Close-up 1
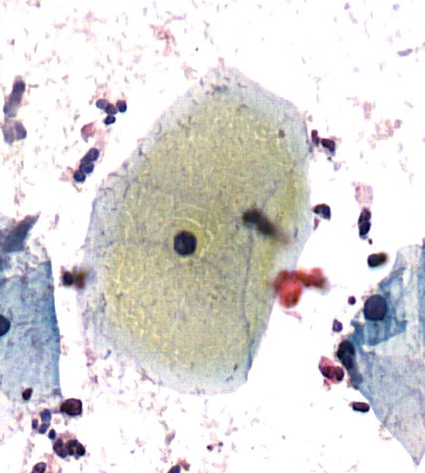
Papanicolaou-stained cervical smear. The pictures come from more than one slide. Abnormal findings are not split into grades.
{"screening_result": "normal cells (NILM)"}
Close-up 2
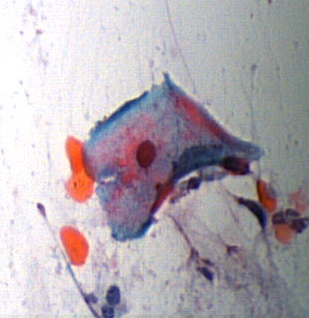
{"screening_result": "normal cells (NILM)"}
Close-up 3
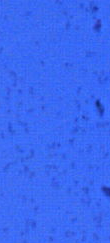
{"screening_result": "not interpretable"}
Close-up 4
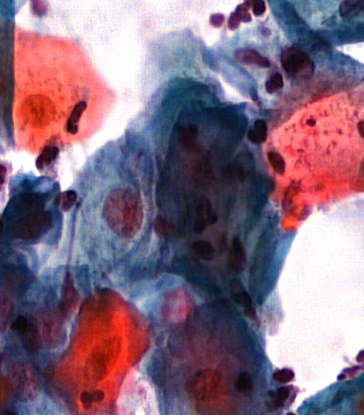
{"screening_result": "abnormal cells (epithelial cell abnormality)"}
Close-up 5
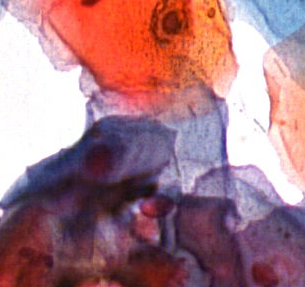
{"screening_result": "normal cells (NILM)"}
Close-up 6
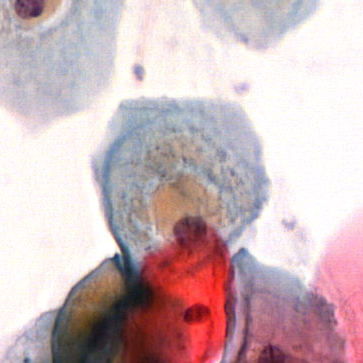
{"screening_result": "normal cells (NILM)"}
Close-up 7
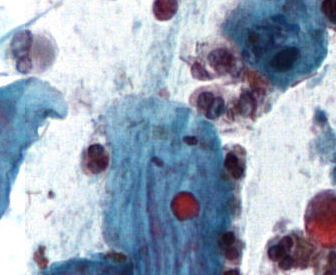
{"screening_result": "normal cells (NILM)"}
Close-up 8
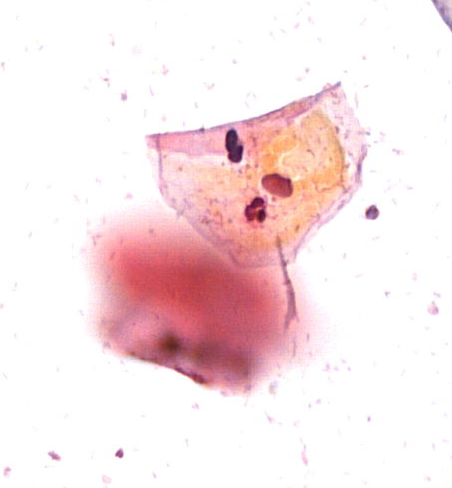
{"screening_result": "normal cells (NILM)"}